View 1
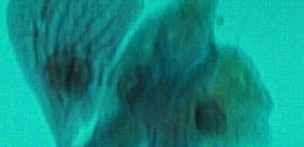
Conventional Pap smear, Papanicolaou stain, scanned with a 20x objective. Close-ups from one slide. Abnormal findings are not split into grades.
Read as normal, NILM.
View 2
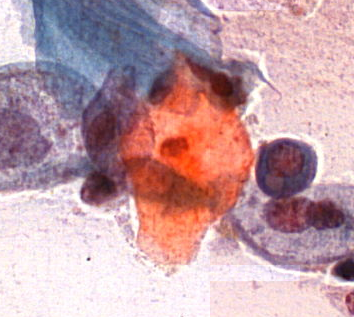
Abnormal cells (epithelial cell abnormality).
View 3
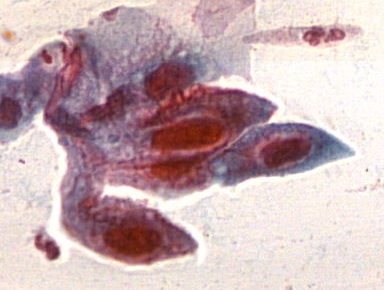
Interpretation: abnormal cells (epithelial cell abnormality).
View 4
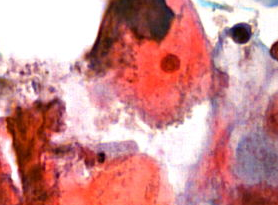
Read as normal, NILM.
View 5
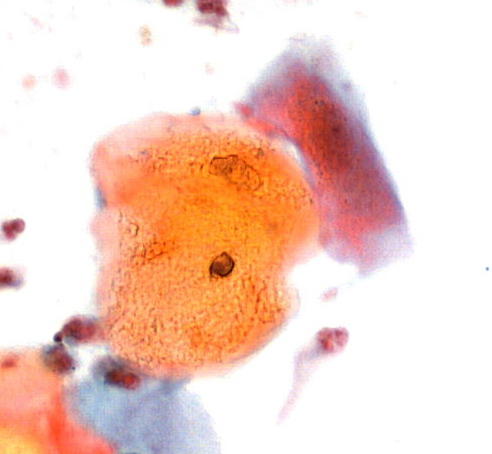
Seen here: normal, NILM.
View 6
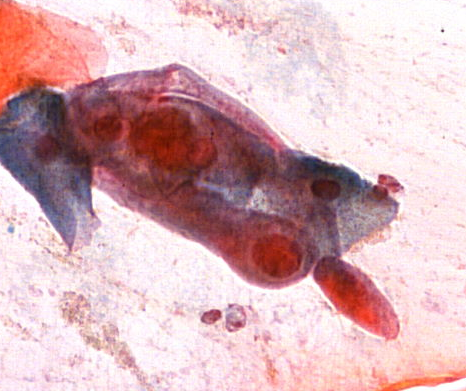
Read as abnormal cells (epithelial cell abnormality).
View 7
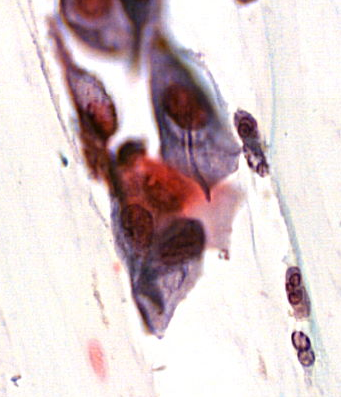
Abnormal cells (epithelial cell abnormality).
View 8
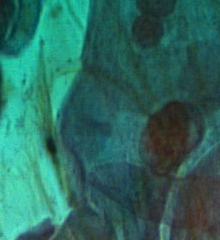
Read as abnormal cells (epithelial cell abnormality).